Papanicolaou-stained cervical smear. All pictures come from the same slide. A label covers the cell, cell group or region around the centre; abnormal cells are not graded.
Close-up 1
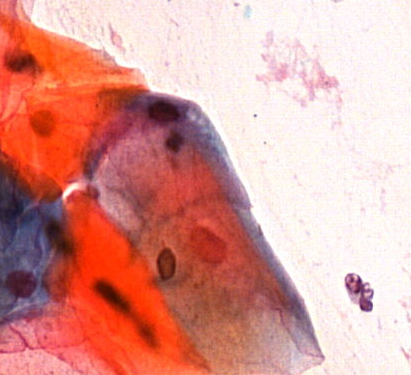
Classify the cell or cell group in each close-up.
Seen here: no epithelial abnormality (NILM).
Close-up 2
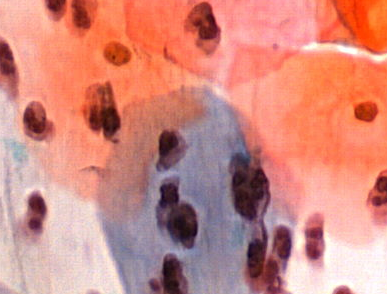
Not suitable for evaluation.
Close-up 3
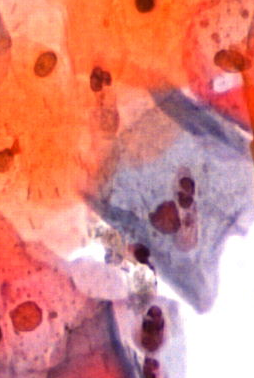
Interpretation: no epithelial abnormality (NILM).
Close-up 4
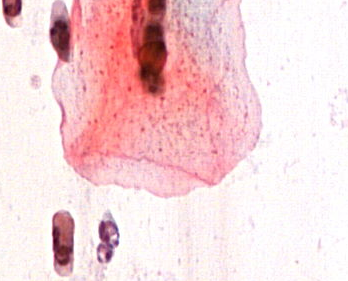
Interpretation: not suitable for evaluation.